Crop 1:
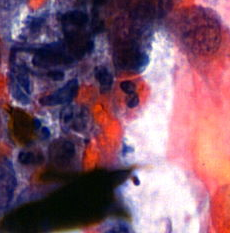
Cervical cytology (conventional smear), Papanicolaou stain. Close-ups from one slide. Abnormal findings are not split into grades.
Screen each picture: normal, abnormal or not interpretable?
Read as abnormal cells (epithelial cell abnormality).
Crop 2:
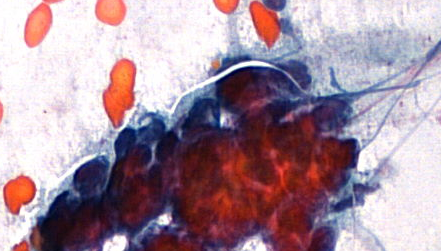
Classified as abnormal cells (epithelial cell abnormality).
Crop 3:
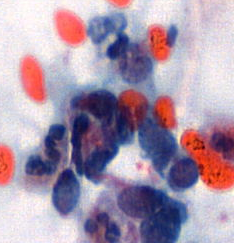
Read as abnormal cells (epithelial cell abnormality).
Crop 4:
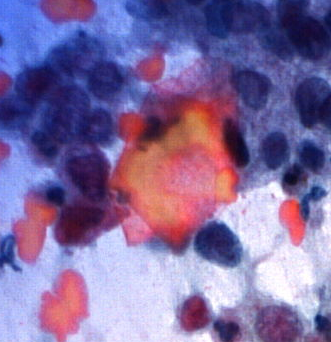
Interpretation: abnormal cells (epithelial cell abnormality).
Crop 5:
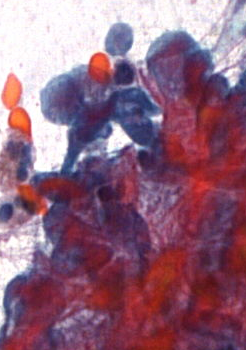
Read as abnormal cells (epithelial cell abnormality).
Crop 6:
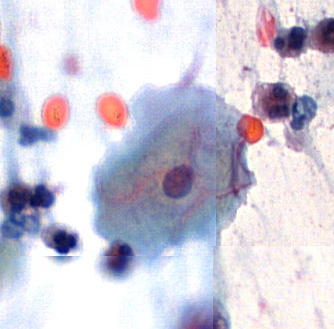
Interpretation: normal, NILM.
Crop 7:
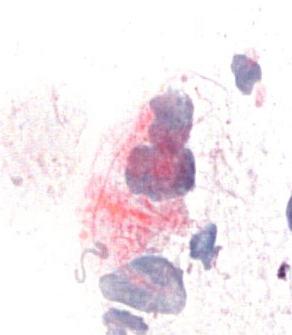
Seen here: abnormal cells (epithelial cell abnormality).
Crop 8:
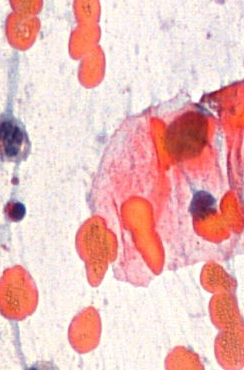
Interpretation: abnormal cells (epithelial cell abnormality).